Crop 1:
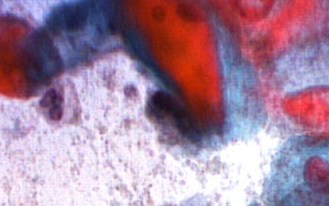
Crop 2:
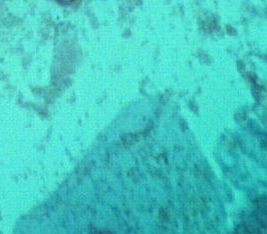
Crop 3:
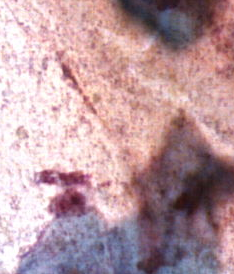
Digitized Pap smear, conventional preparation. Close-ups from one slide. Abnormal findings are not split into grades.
Crop 1: normal cells (NILM)
Crop 2: not interpretable
Crop 3: not interpretable